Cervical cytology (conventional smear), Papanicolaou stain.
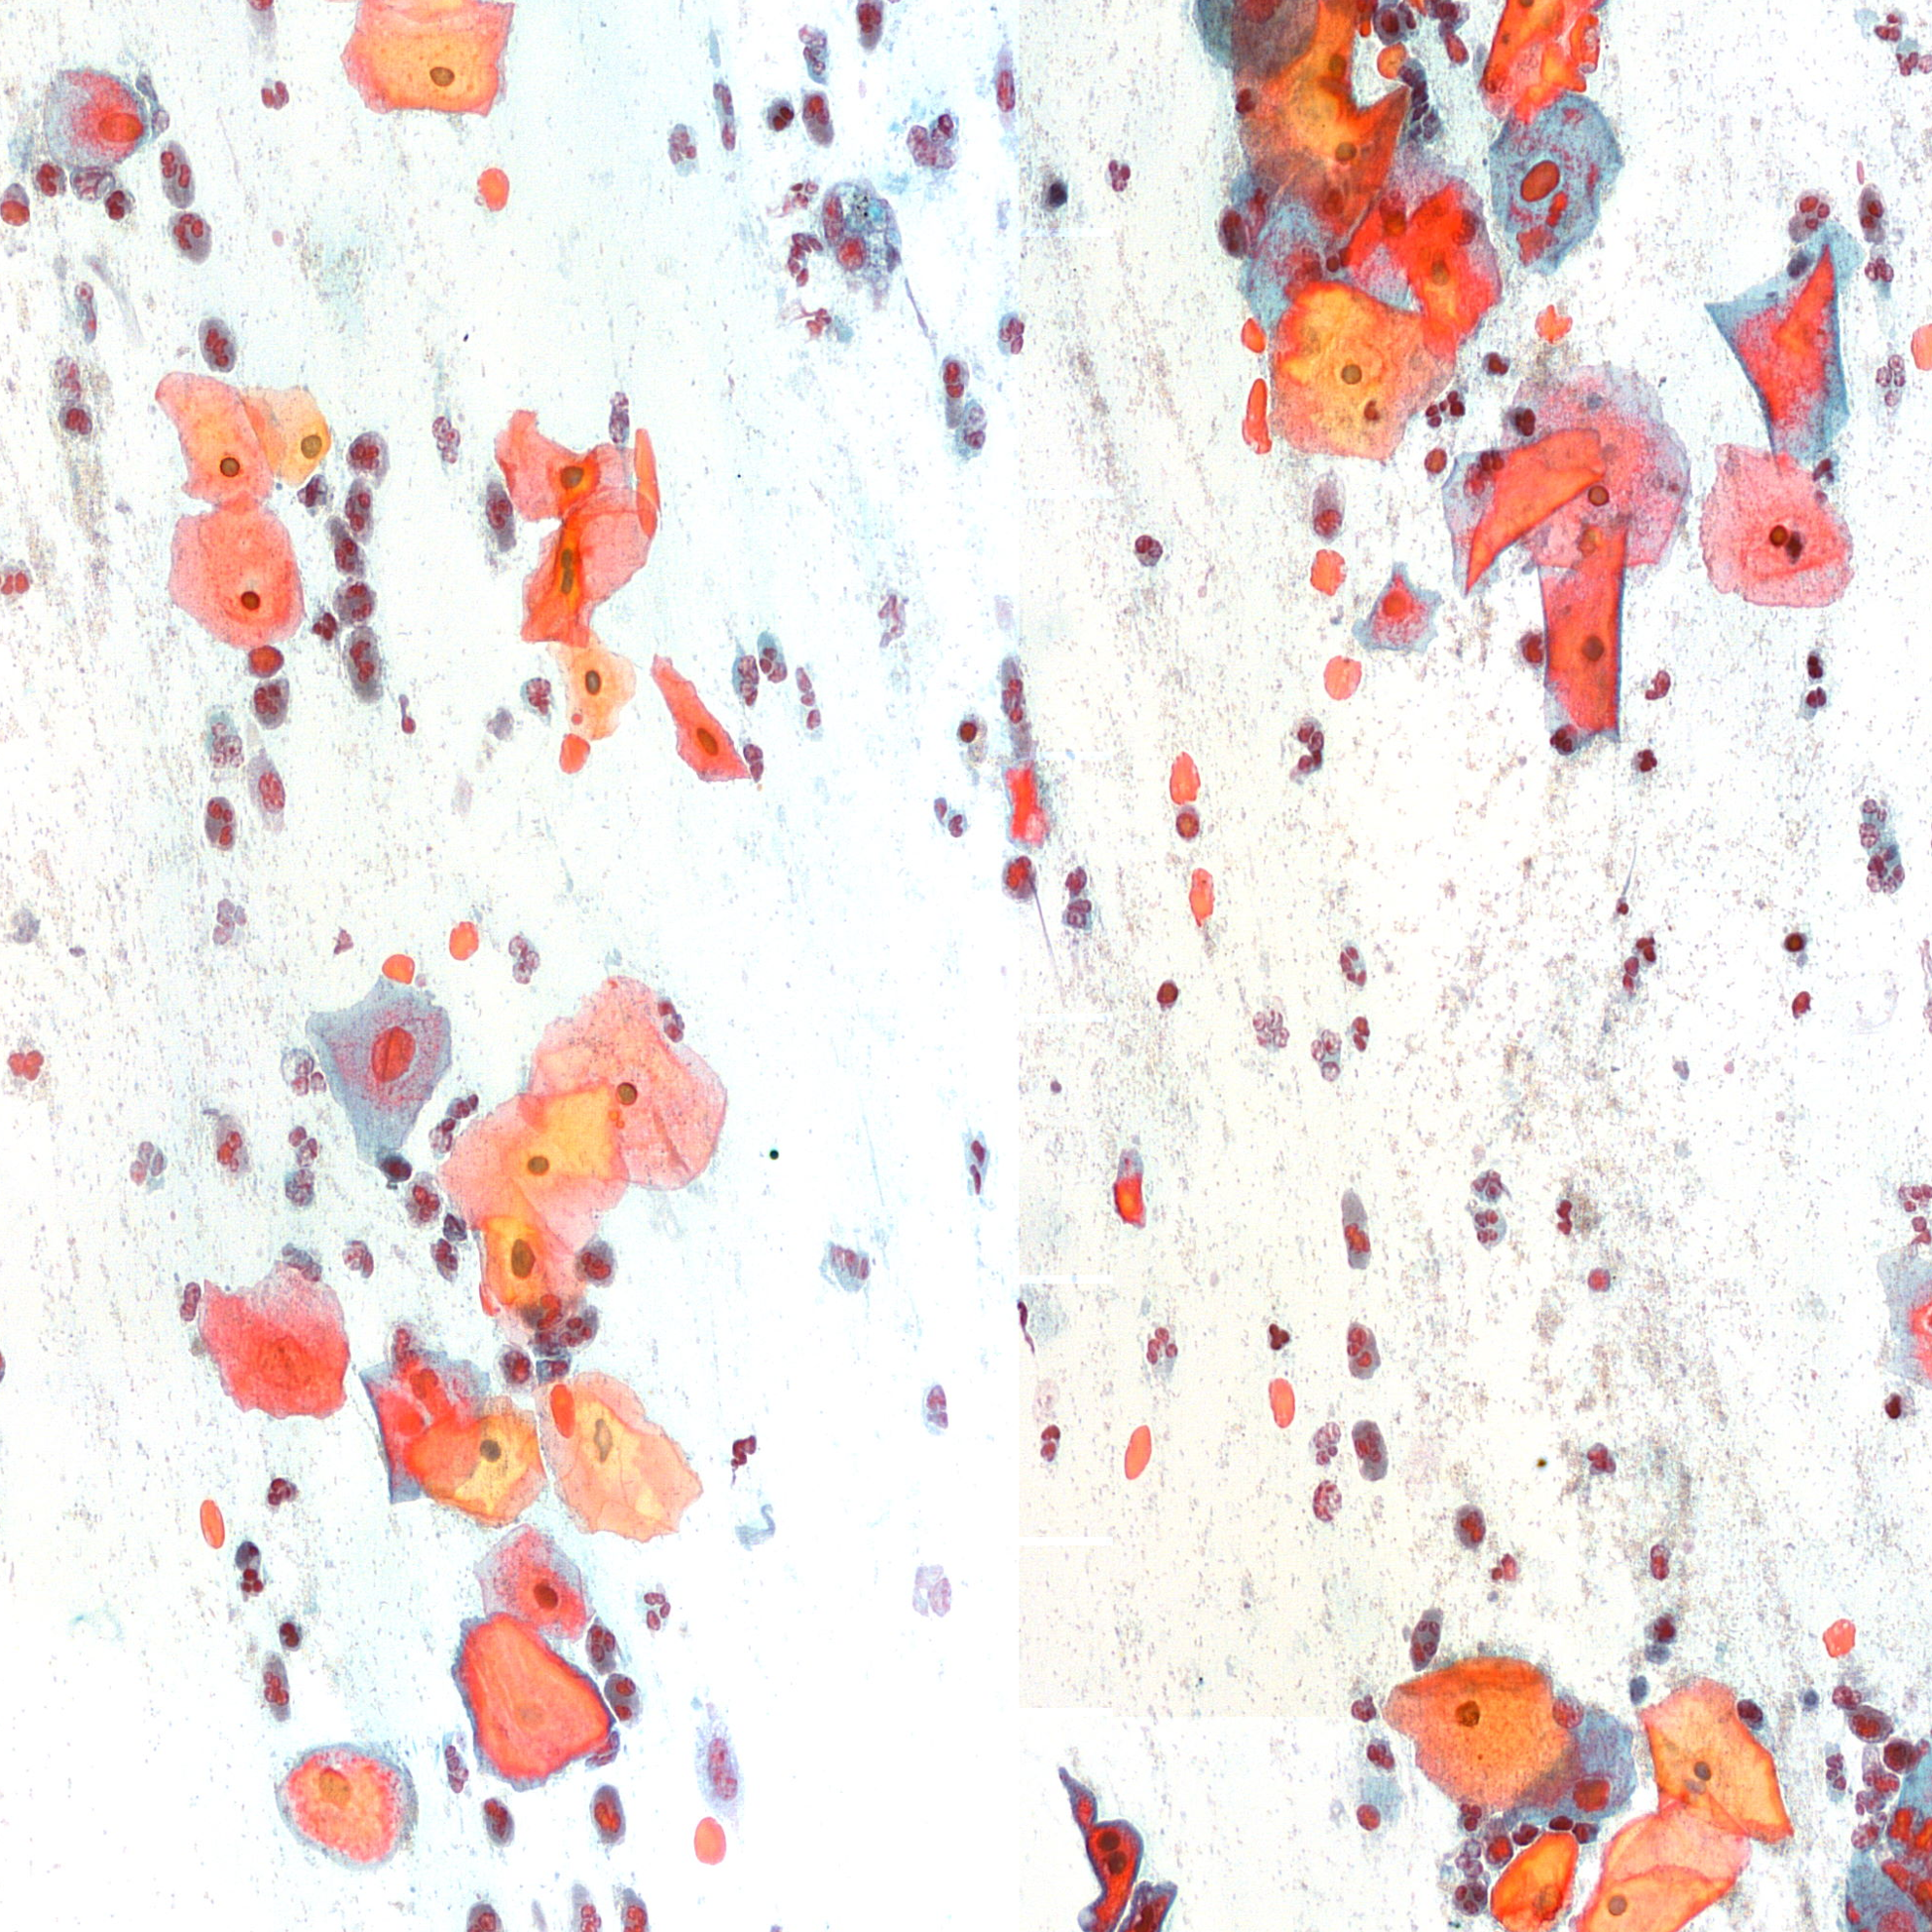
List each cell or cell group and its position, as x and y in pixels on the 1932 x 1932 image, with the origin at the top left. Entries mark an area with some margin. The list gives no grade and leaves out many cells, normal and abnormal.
- x=440, y=56: normal cells (NILM)
- x=1791, y=334: not interpretable
- x=1775, y=533: normal cells (NILM)
- x=587, y=553: normal cells (NILM)
- x=1566, y=557: normal cells (NILM)
- x=627, y=1072: normal cells (NILM)
- x=440, y=1442: normal cells (NILM)
- x=616, y=1471: normal cells (NILM)
- x=536, y=1673: normal cells (NILM)